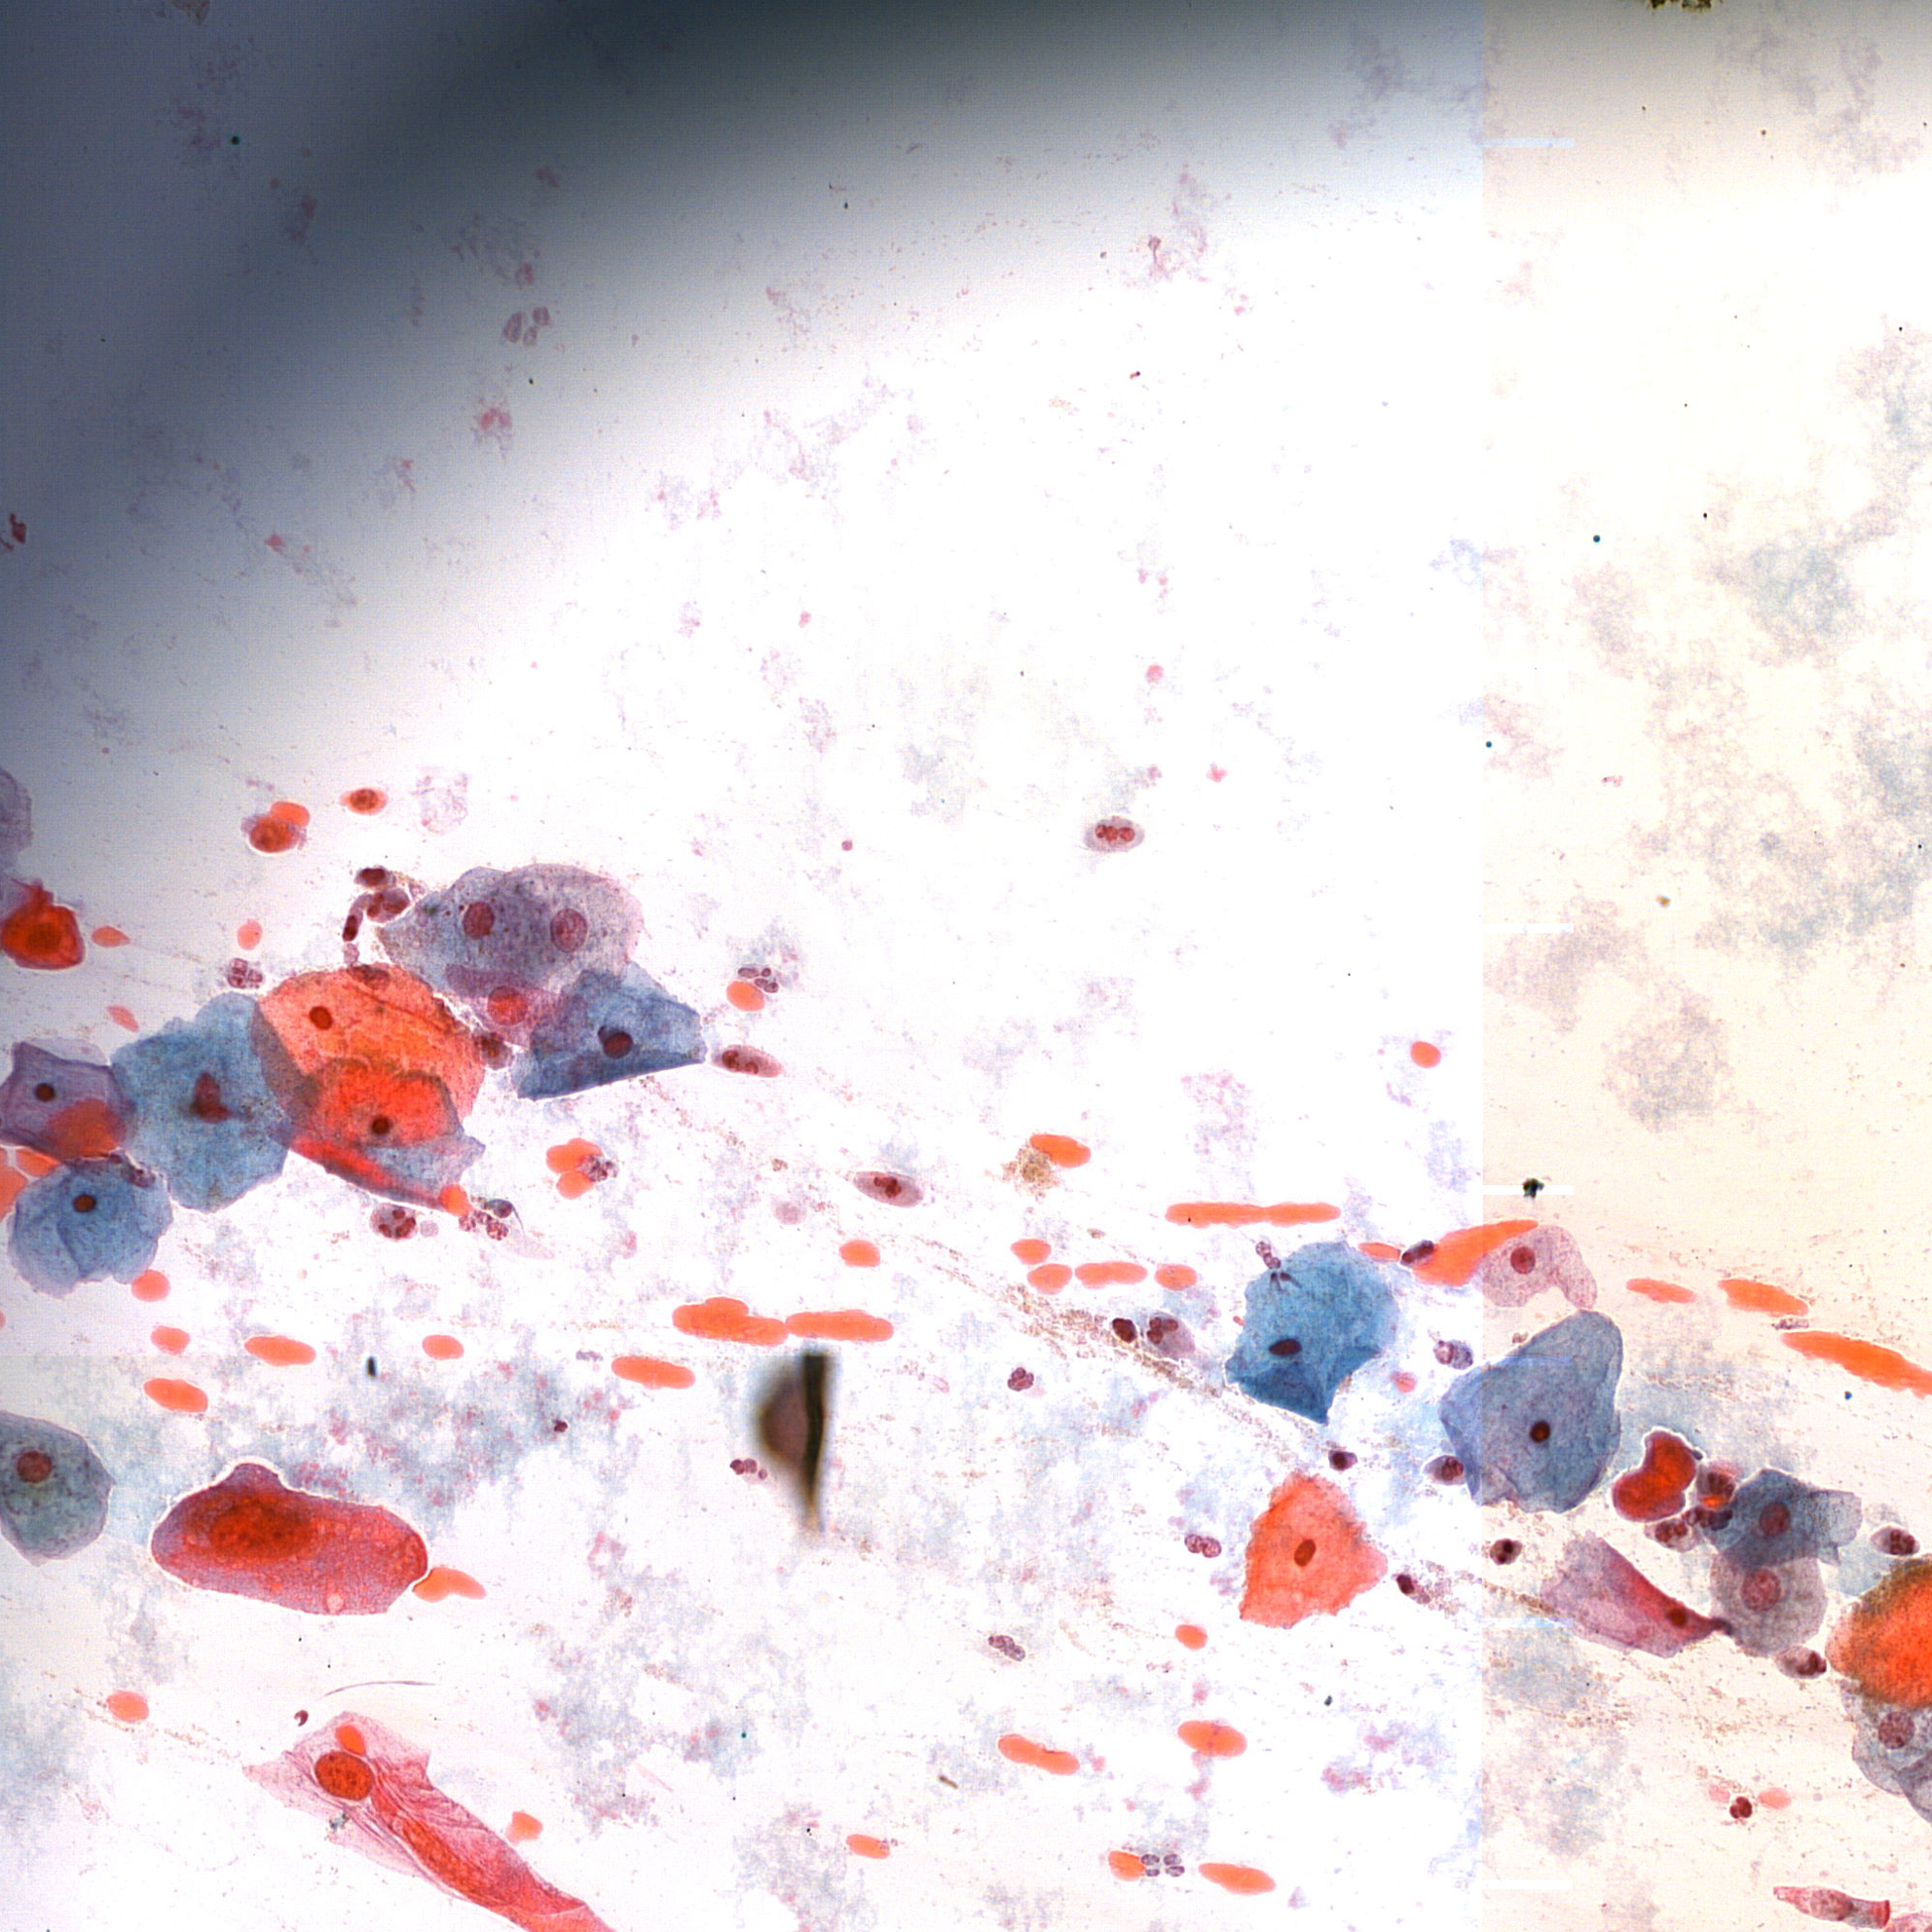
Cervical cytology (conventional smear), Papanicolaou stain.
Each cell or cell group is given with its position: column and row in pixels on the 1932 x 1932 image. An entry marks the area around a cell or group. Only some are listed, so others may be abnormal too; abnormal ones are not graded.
Epithelial cell abnormality: column 328, row 1544; column 414, row 1810
Normal, NILM: column 207, row 1174; column 96, row 1192; column 1307, row 1332; column 1525, row 1429; column 1308, row 1549